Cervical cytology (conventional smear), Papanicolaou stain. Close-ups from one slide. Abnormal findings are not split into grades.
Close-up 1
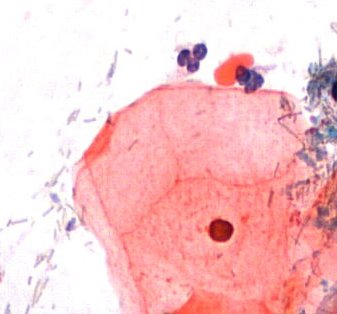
Seen here: negative for intraepithelial lesion or malignancy (NILM).
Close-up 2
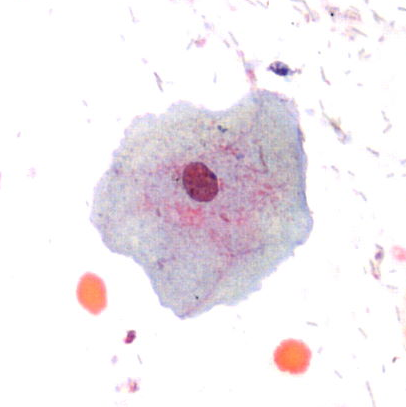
Seen here: negative for intraepithelial lesion or malignancy (NILM).